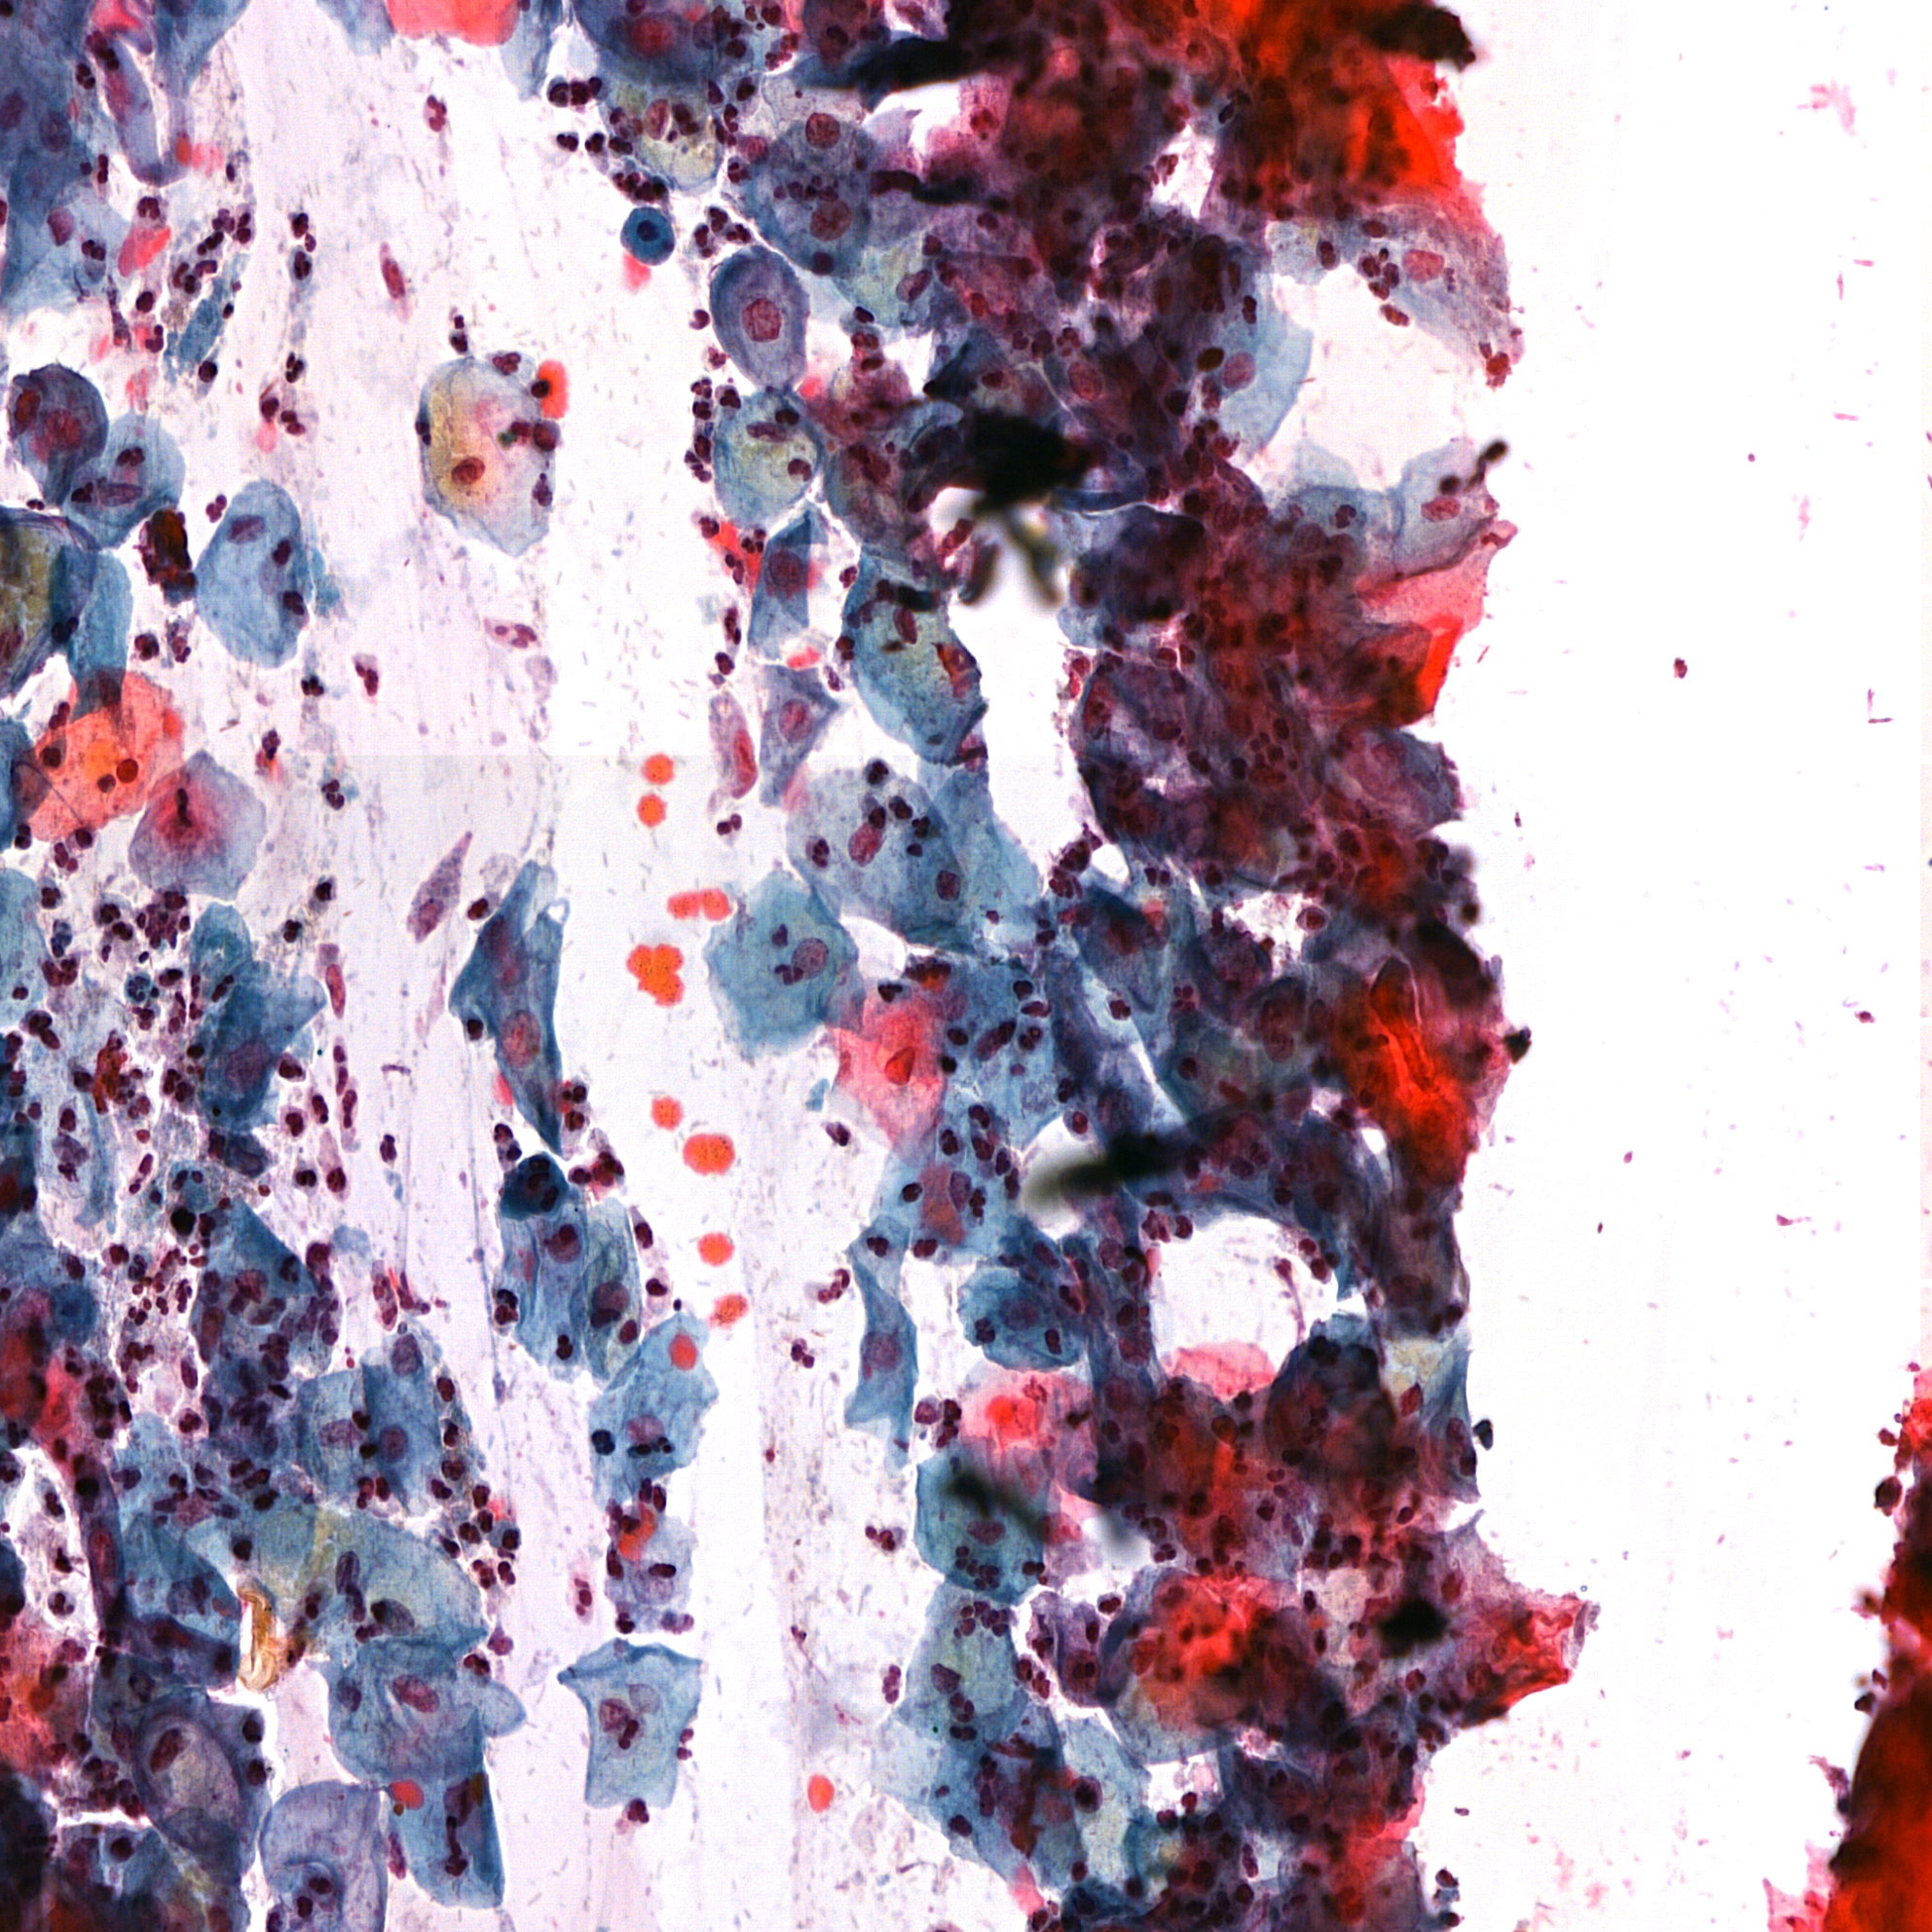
Conventional Pap smear, Papanicolaou stain, scanned with a 20x objective.
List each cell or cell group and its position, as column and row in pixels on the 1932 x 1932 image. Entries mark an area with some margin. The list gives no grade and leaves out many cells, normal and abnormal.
1. Normal cells (NILM): column 1230, row 308
2. Epithelial cell abnormality: column 760, row 326
3. Normal cells (NILM): column 490, row 452
4. Normal cells (NILM): column 1417, row 535
5. Normal cells (NILM): column 258, row 575
6. Epithelial cell abnormality: column 359, row 1451
7. Normal cells (NILM): column 411, row 1678
8. Normal cells (NILM): column 638, row 1727